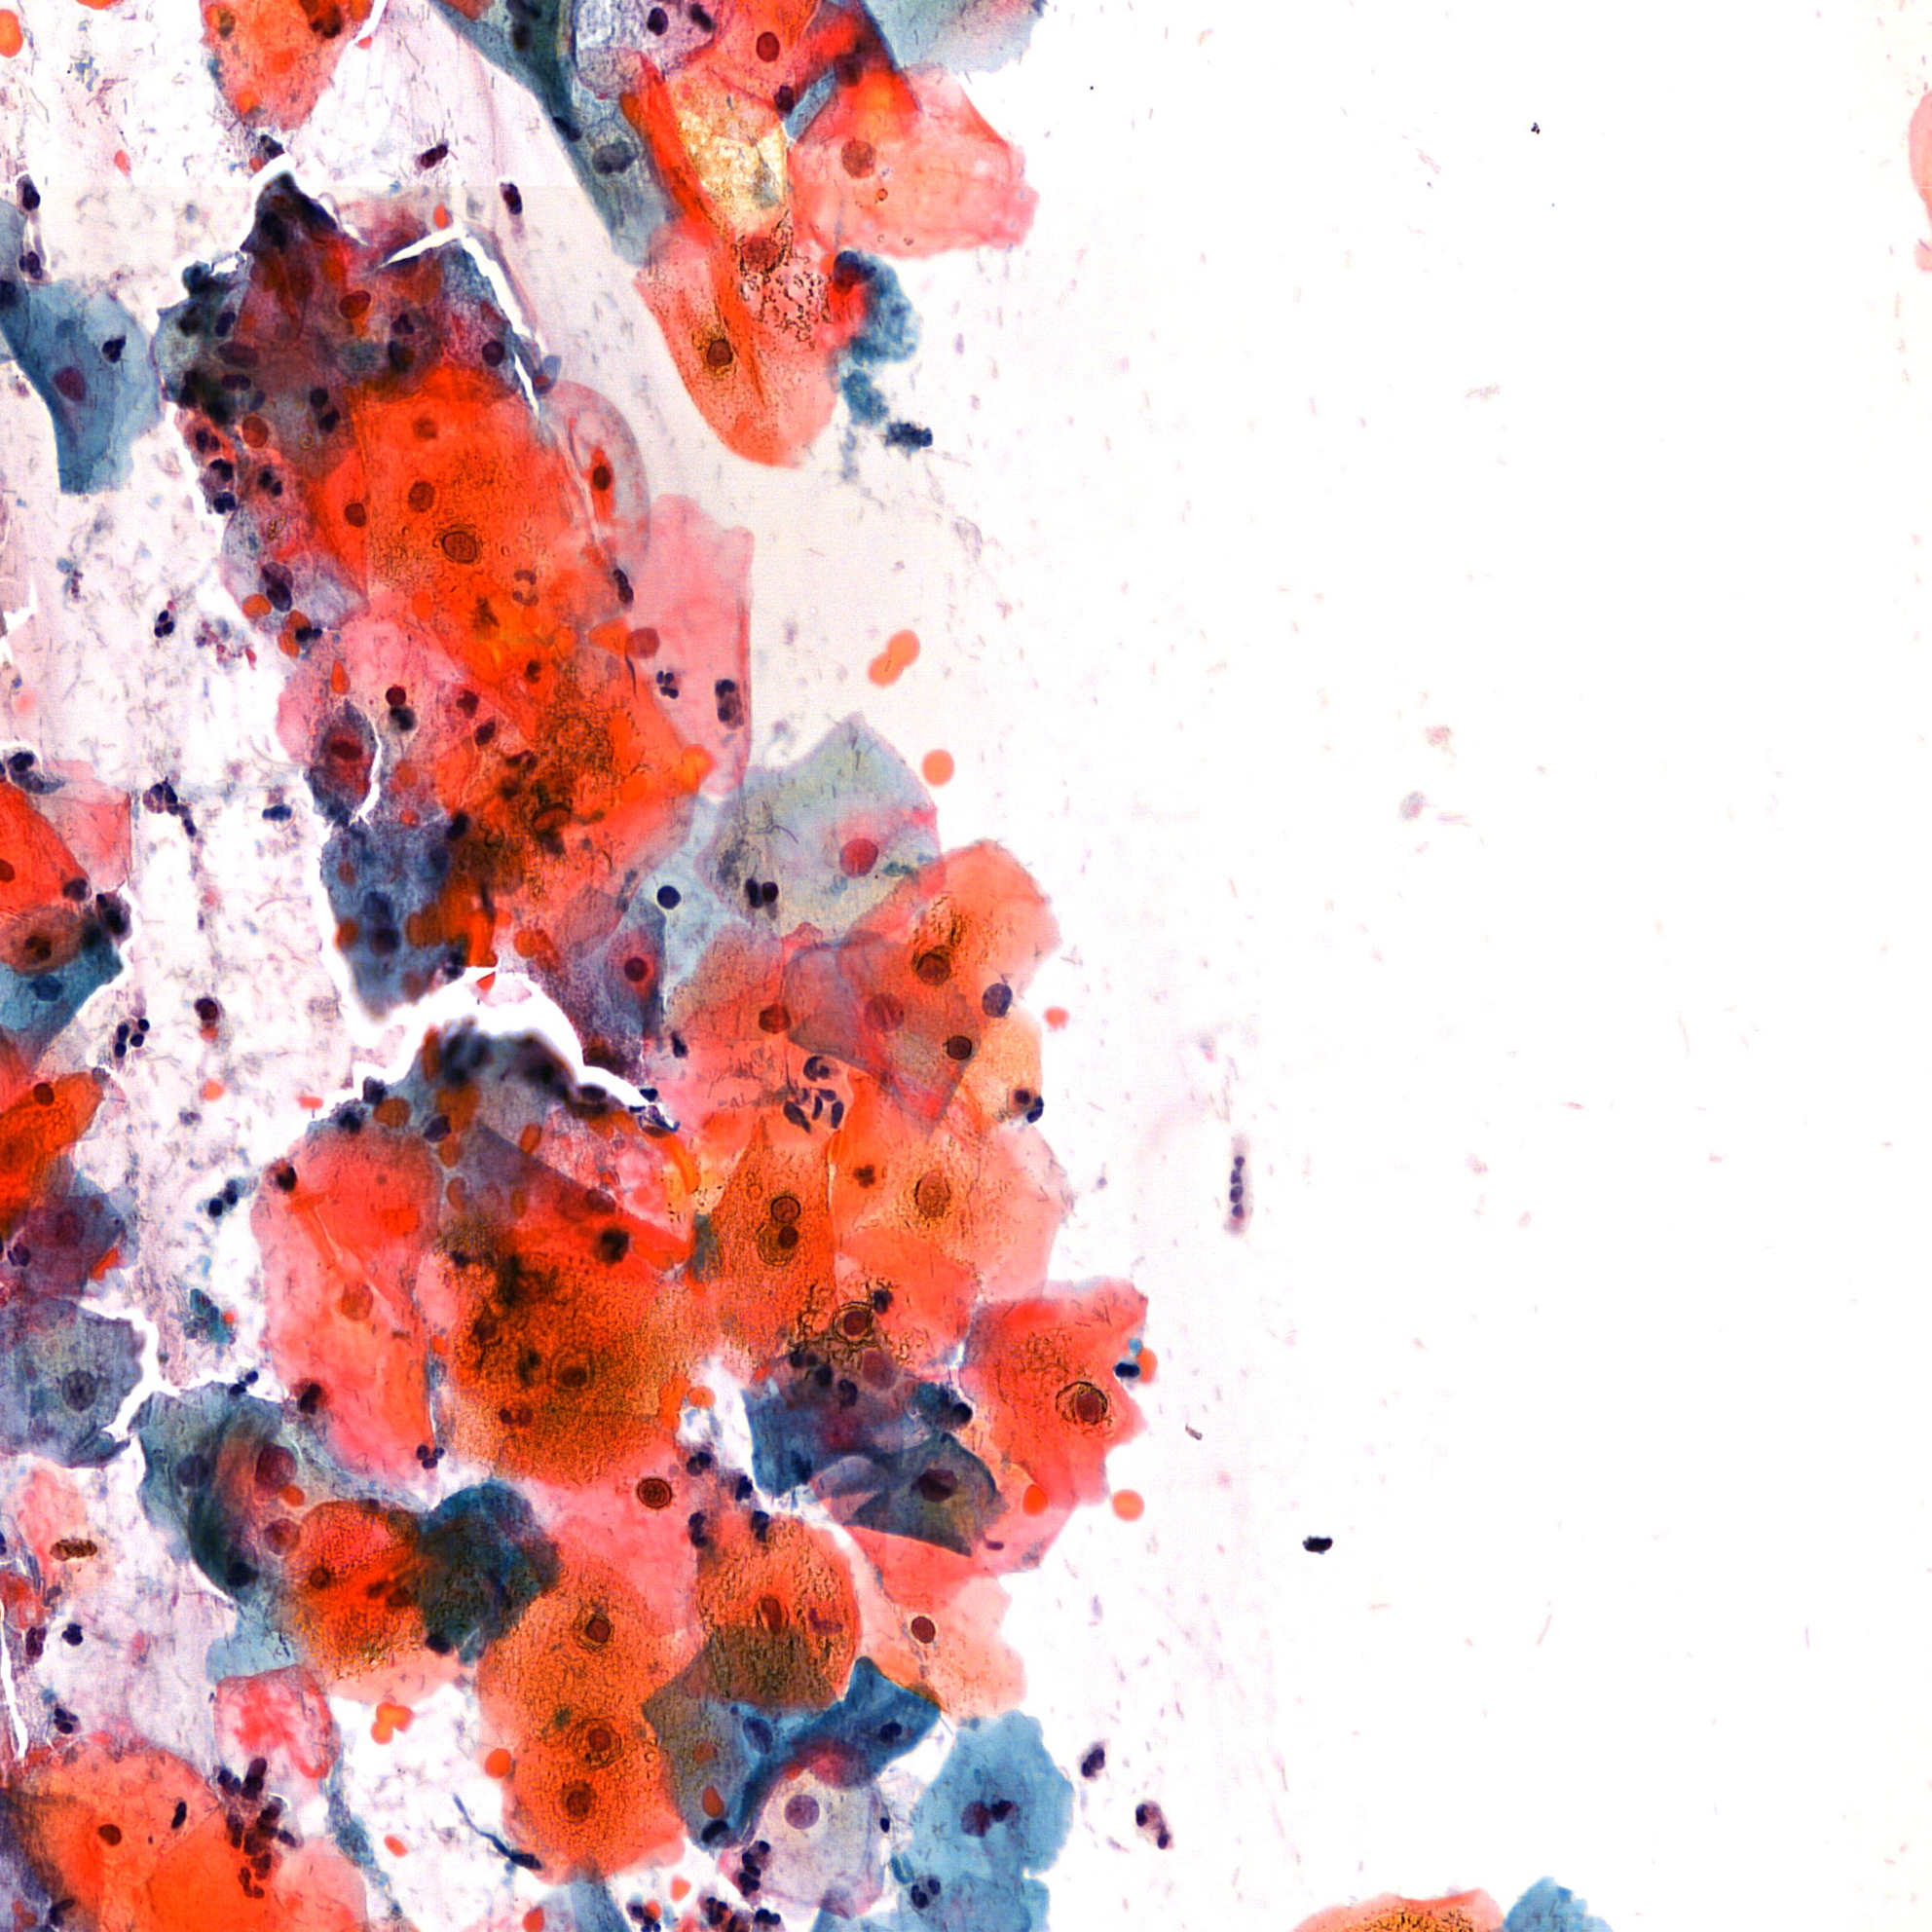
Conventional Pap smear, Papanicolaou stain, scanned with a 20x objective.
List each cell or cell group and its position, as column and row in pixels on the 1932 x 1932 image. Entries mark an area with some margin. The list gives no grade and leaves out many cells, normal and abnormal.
Negative for intraepithelial lesion or malignancy (NILM): column 814, row 831; column 611, row 969; column 65, row 1350; column 483, row 1570; column 777, row 1736; column 974, row 1787